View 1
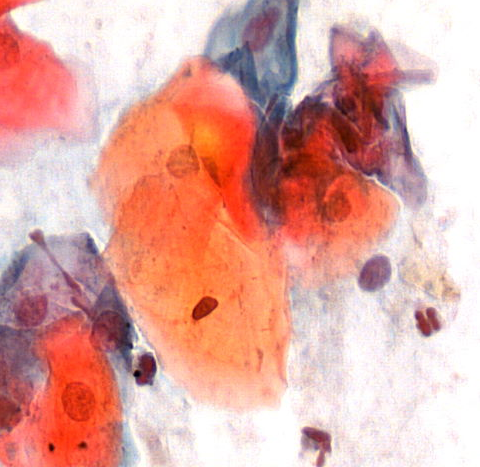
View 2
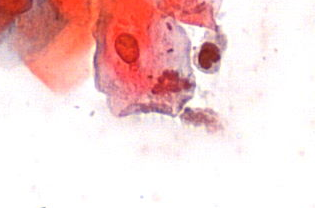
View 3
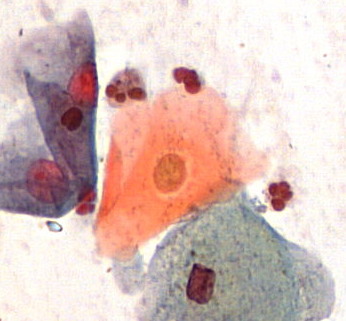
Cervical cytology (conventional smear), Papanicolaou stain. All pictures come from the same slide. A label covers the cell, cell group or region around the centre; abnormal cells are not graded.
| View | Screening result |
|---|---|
| 1 | normal cells (NILM) |
| 2 | normal cells (NILM) |
| 3 | normal cells (NILM) |